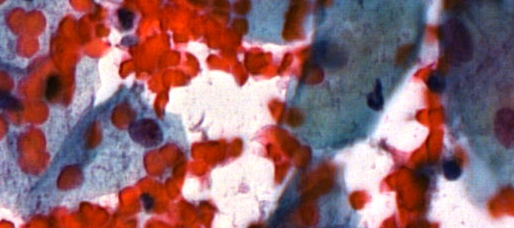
Papanicolaou-stained cervical smear.
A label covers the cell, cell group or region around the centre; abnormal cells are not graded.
Negative for intraepithelial lesion or malignancy (NILM).